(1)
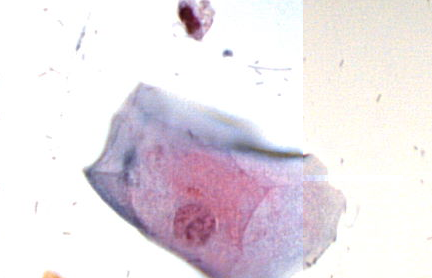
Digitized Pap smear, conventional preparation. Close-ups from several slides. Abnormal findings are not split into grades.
Read as negative for intraepithelial lesion or malignancy (NILM).
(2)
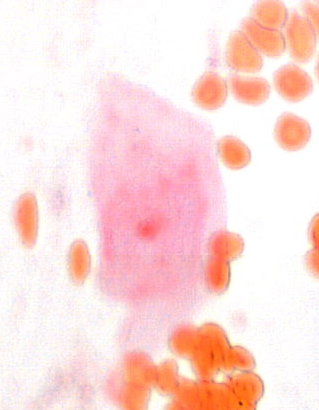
Read as not interpretable.
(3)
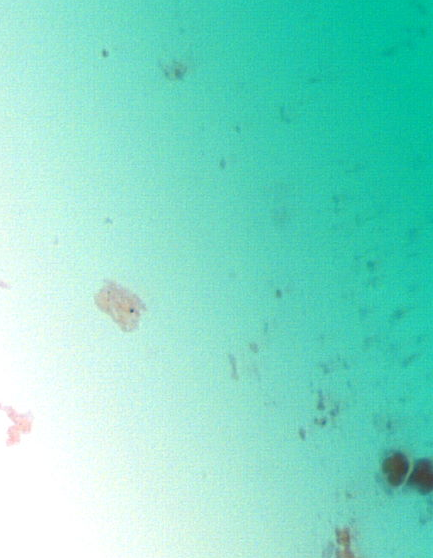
Not interpretable.